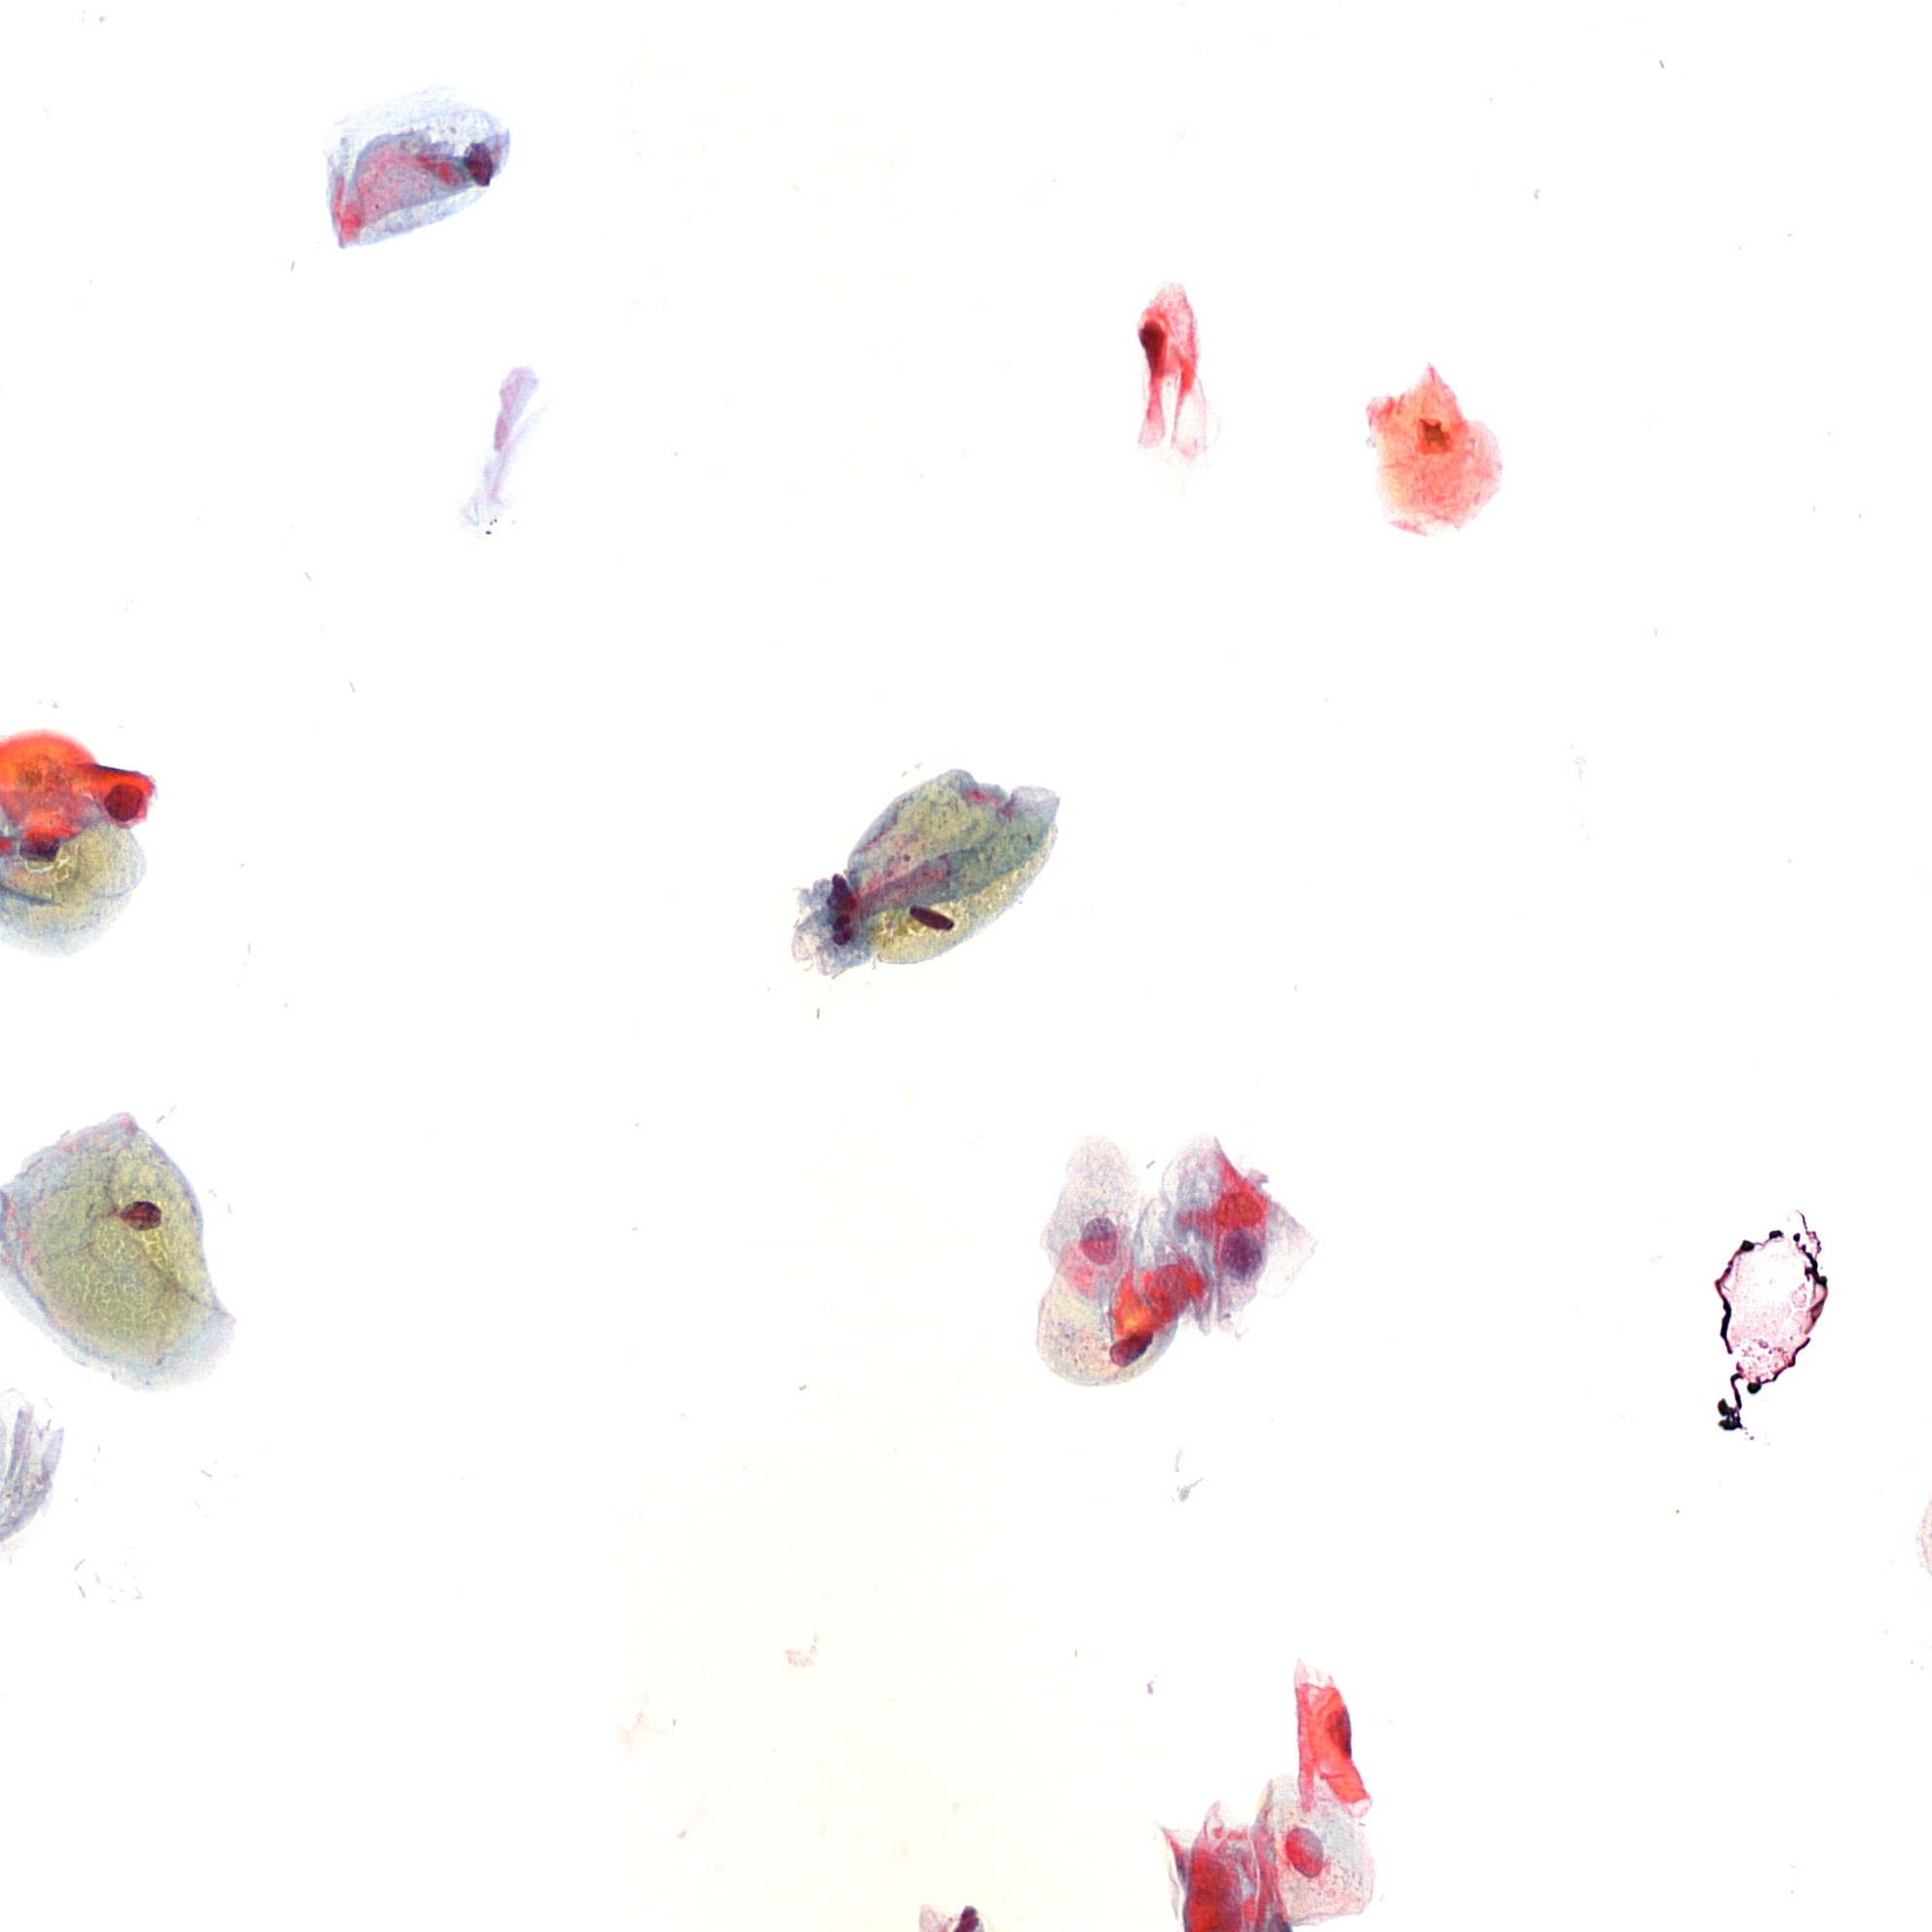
Conventional Pap smear, Papanicolaou stain, scanned with a 20x objective.
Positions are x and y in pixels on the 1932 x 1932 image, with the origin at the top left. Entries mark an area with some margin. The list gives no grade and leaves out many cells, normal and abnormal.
- x=1430, y=455: normal cells (NILM)
- x=59, y=826: normal cells (NILM)
- x=918, y=873: normal cells (NILM)
- x=116, y=1245: normal cells (NILM)
- x=1232, y=1883: abnormal cells (epithelial cell abnormality)